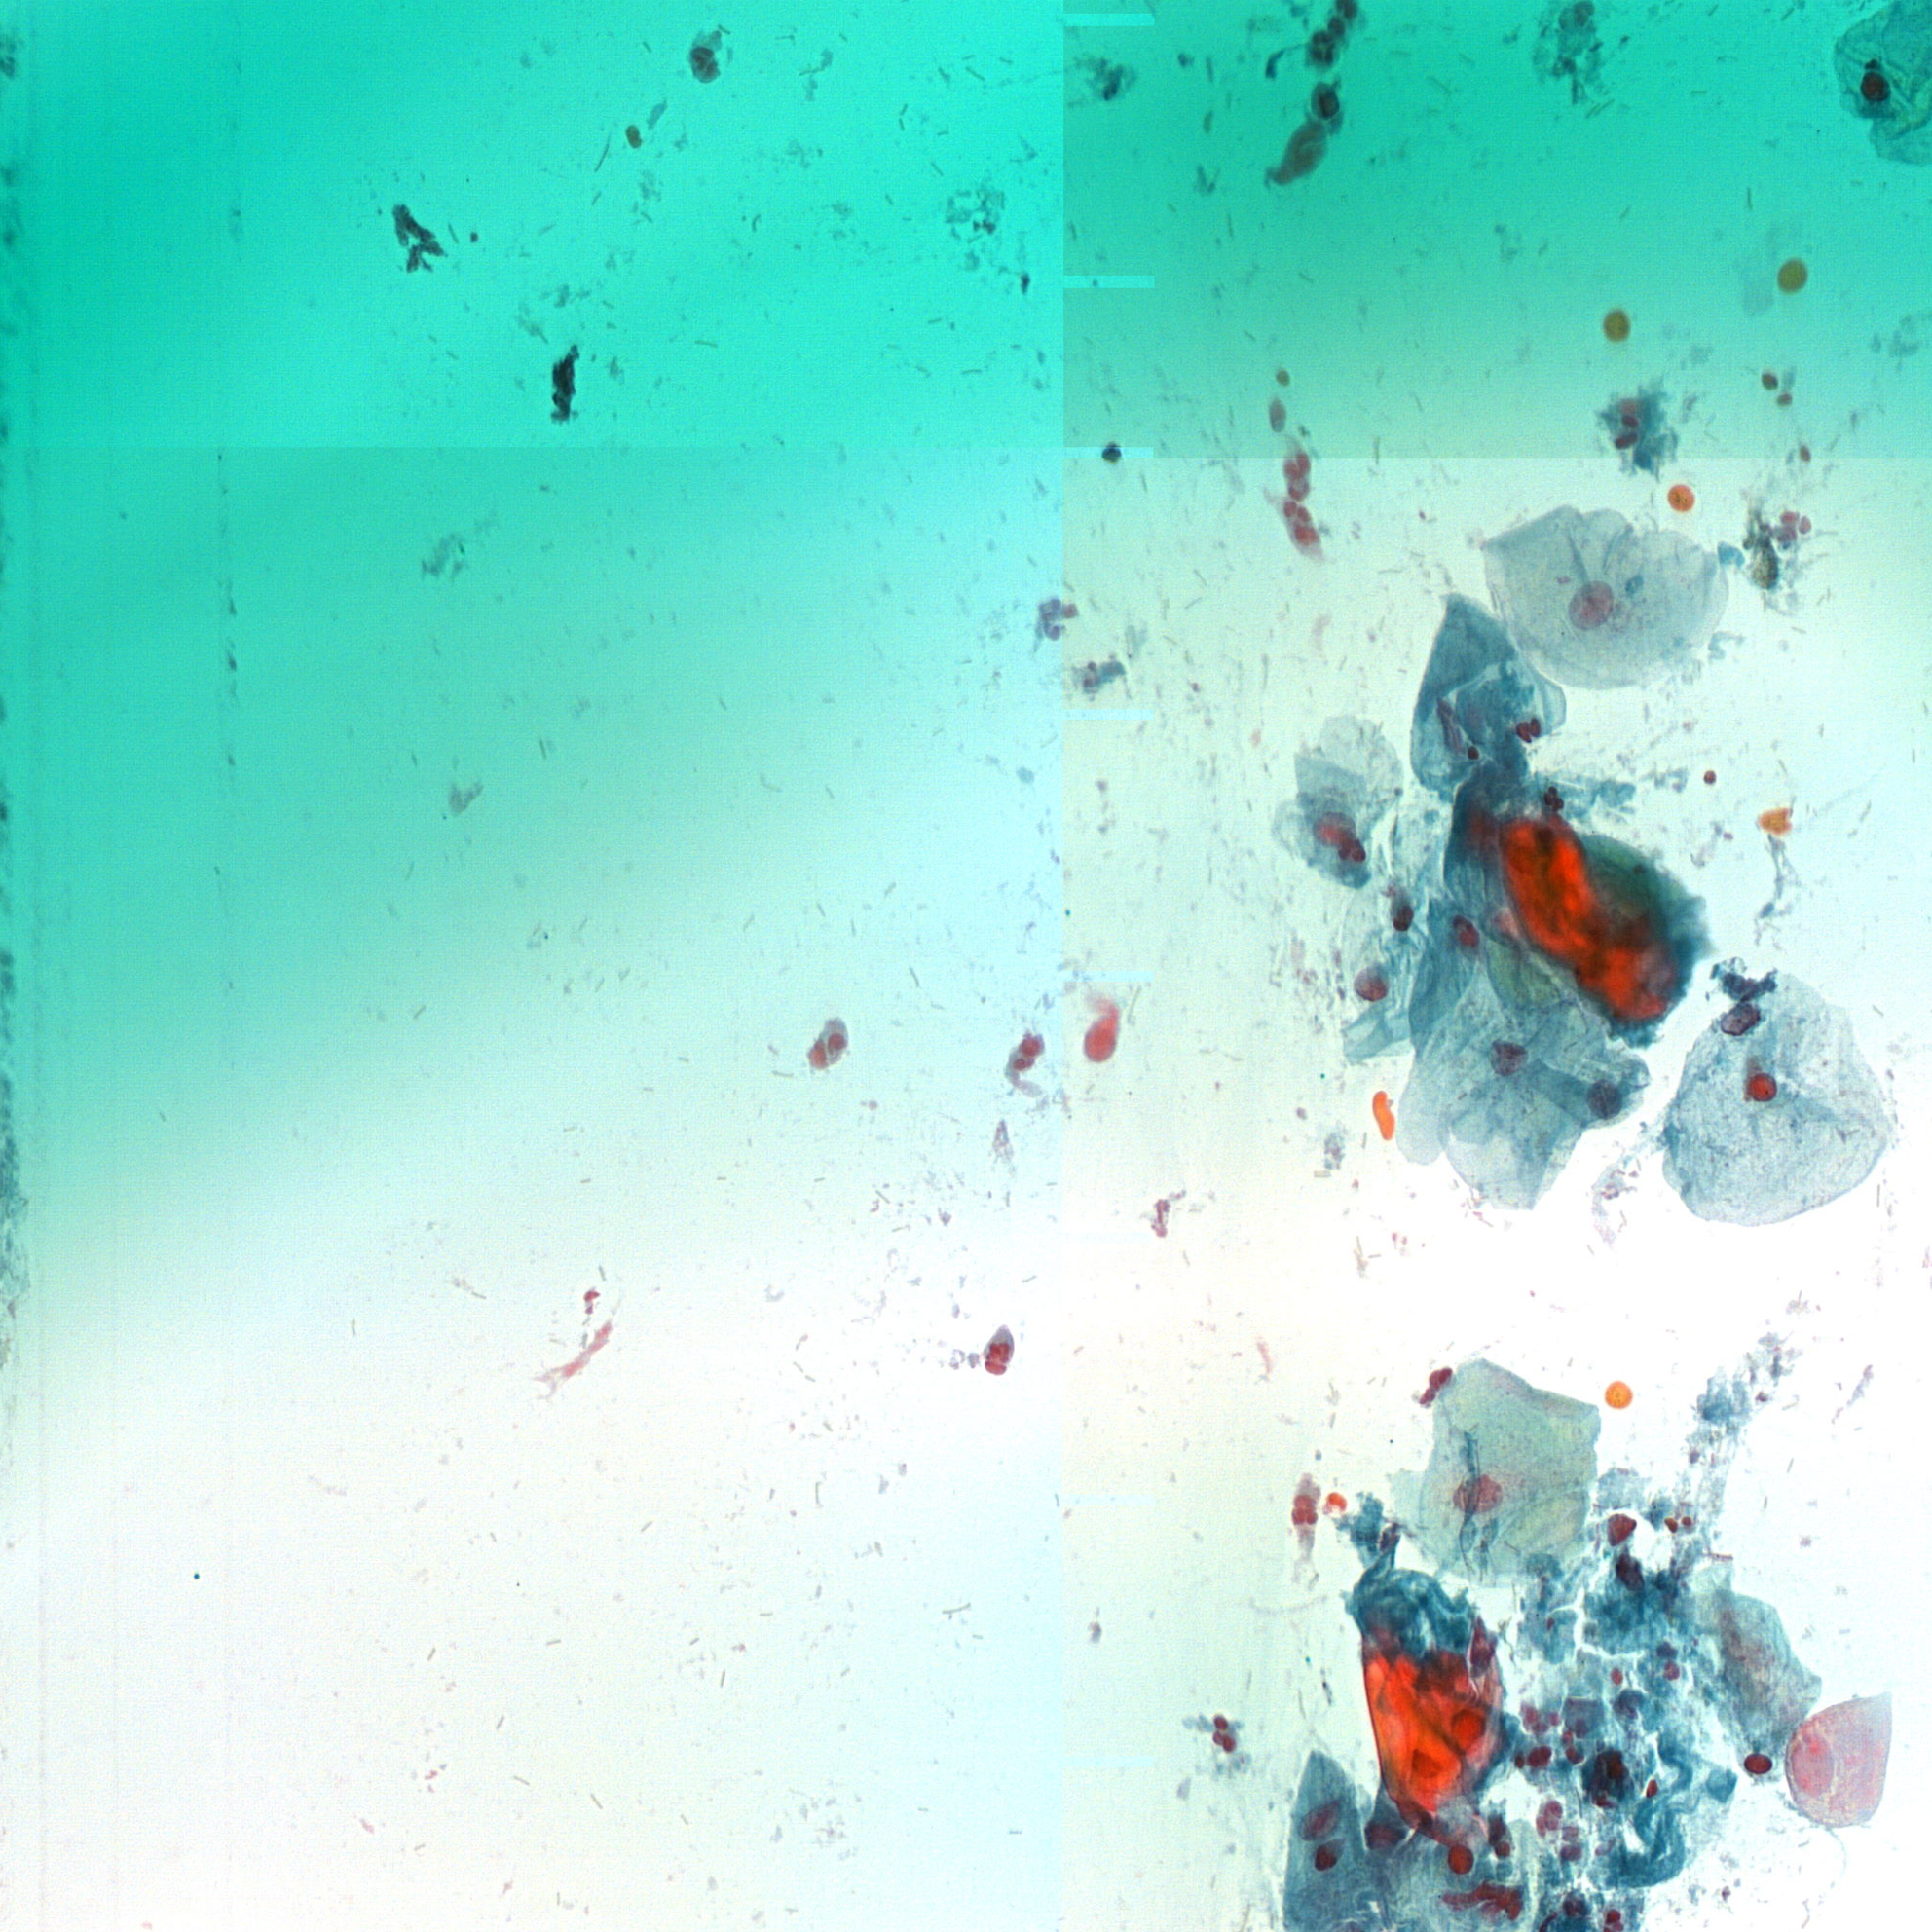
Digitized Pap smear, conventional preparation.
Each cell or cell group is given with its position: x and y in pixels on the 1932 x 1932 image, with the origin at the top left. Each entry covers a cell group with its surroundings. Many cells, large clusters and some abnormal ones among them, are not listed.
Normal cells (NILM): x=1564, y=664; x=1555, y=1022; x=1751, y=1103; x=1503, y=1470